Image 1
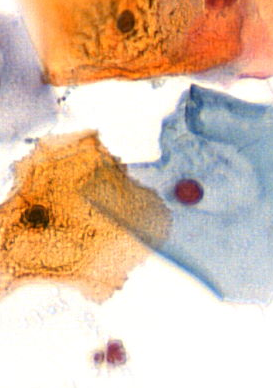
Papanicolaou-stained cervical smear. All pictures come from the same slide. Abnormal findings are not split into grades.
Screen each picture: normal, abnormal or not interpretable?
Classified as negative for intraepithelial lesion or malignancy (NILM).
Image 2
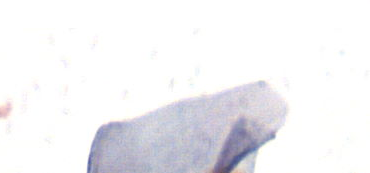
Seen here: not interpretable.
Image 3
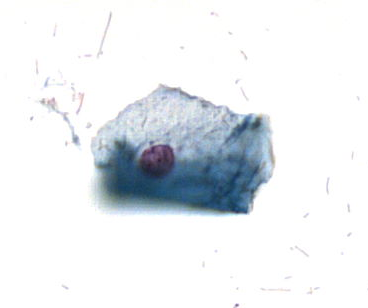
Classified as not interpretable.
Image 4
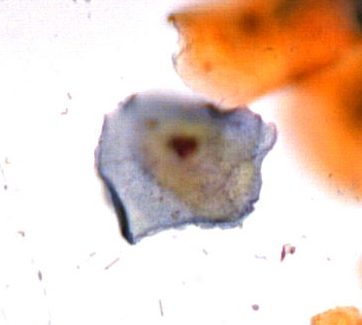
Negative for intraepithelial lesion or malignancy (NILM).
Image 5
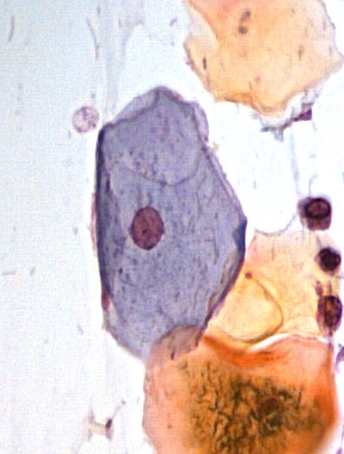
Negative for intraepithelial lesion or malignancy (NILM).
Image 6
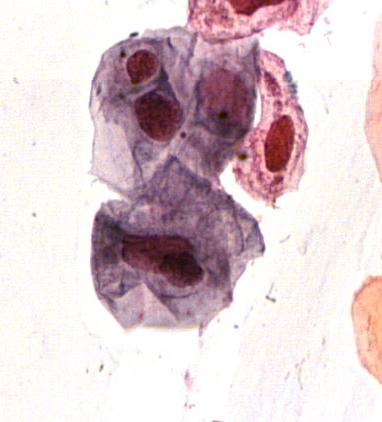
Read as epithelial cell abnormality.